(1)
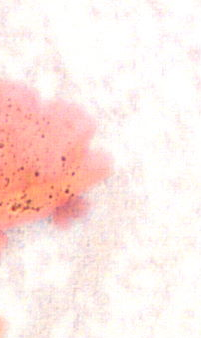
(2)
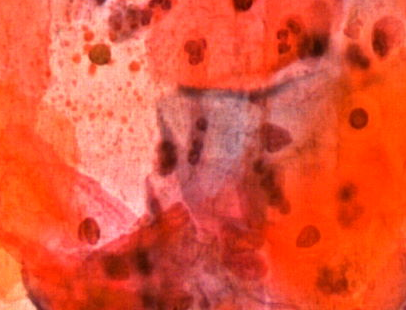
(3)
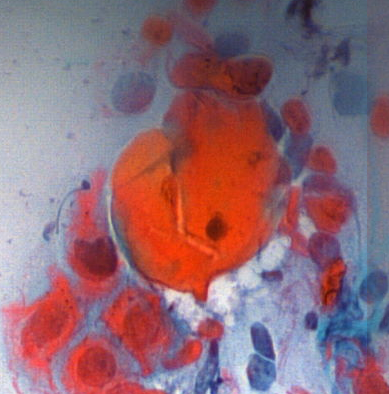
Papanicolaou-stained cervical smear.
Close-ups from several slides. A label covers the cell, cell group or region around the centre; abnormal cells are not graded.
Image 1: not interpretable
Image 2: no epithelial abnormality (NILM)
Image 3: no epithelial abnormality (NILM)